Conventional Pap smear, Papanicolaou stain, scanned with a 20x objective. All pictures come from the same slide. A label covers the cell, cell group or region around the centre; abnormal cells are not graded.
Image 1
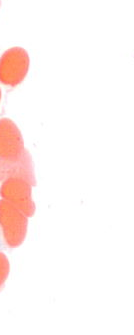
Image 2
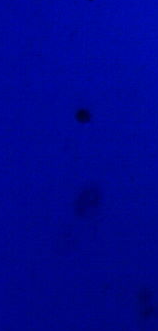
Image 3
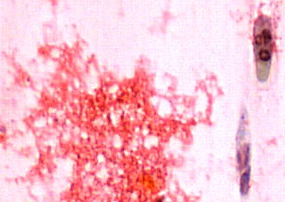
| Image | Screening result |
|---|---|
| 1 | not interpretable |
| 2 | not interpretable |
| 3 | not interpretable |